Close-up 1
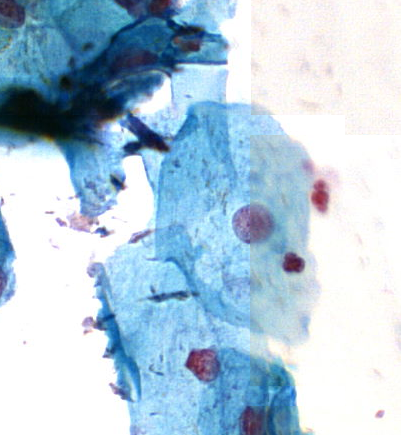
Cervical cytology (conventional smear), Papanicolaou stain.
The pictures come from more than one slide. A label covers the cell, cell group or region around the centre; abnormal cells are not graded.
Read as normal, NILM.
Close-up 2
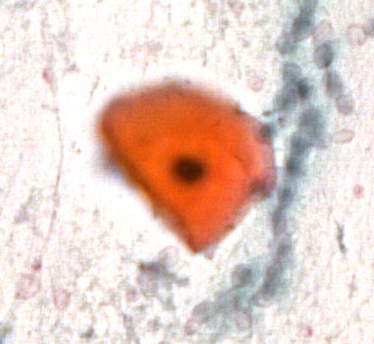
Classified as not interpretable.
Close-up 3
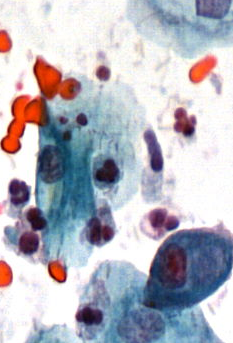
Interpretation: epithelial cell abnormality.
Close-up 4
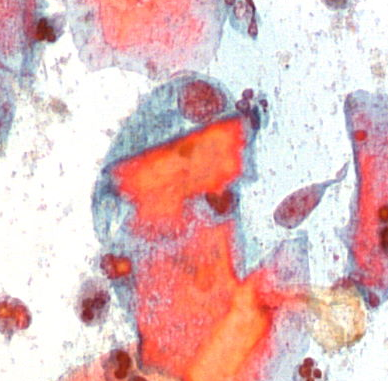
Interpretation: normal, NILM.
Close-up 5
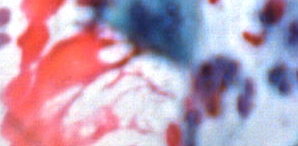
Interpretation: not interpretable.
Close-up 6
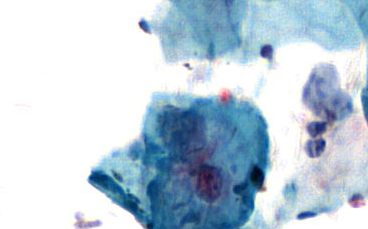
Normal, NILM.